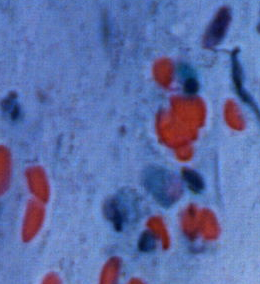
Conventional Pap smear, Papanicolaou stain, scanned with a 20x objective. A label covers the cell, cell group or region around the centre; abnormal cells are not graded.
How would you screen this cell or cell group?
Interpretation: unsuitable for assessment.